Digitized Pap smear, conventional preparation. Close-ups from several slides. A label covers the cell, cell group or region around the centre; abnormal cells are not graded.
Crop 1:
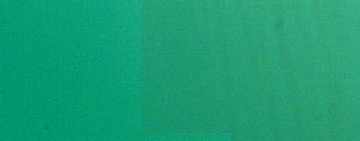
Classified as unsuitable for assessment.
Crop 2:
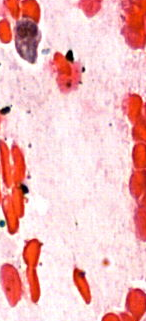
Unsuitable for assessment.
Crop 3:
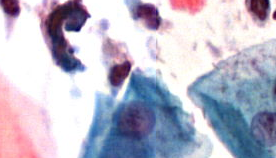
Read as normal, NILM.
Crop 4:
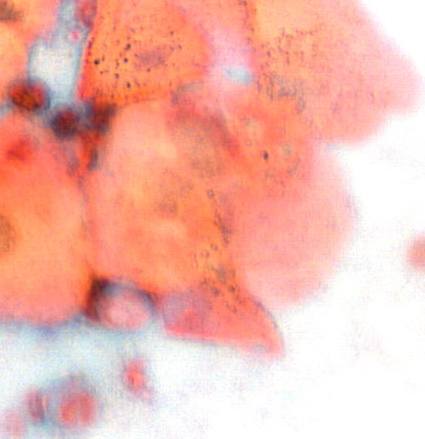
Seen here: unsuitable for assessment.
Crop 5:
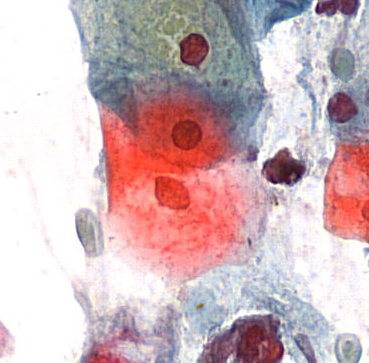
Seen here: normal, NILM.